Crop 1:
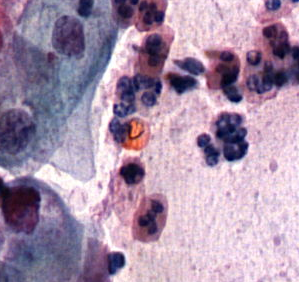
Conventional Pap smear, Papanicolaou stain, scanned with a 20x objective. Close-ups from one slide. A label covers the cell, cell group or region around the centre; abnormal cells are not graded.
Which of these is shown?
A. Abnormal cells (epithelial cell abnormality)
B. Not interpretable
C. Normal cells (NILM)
A. Abnormal cells (epithelial cell abnormality)
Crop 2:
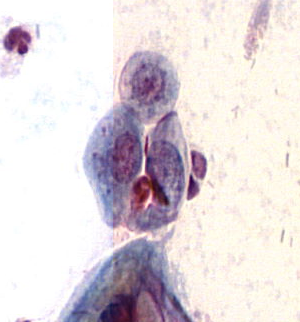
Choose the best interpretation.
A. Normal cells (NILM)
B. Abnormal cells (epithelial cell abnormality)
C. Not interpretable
B. Abnormal cells (epithelial cell abnormality)
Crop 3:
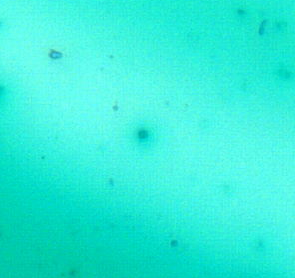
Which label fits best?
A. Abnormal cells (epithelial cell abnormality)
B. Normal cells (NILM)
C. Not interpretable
C. Not interpretable